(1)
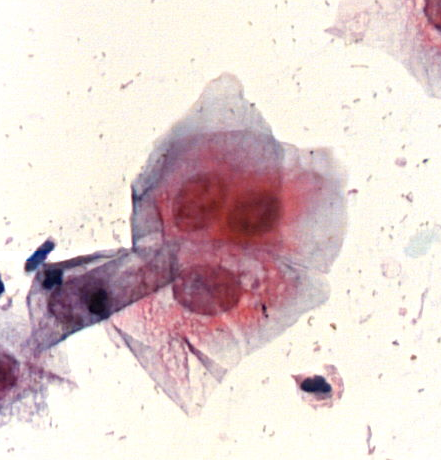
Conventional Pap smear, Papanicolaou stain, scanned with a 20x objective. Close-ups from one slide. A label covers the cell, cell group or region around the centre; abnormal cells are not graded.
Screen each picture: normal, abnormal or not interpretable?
Classified as epithelial cell abnormality.
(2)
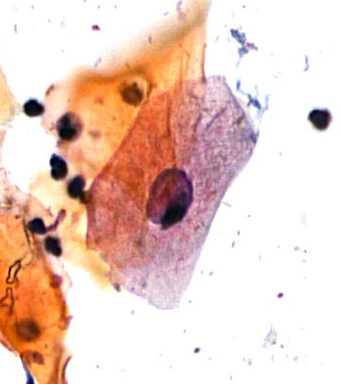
Interpretation: epithelial cell abnormality.
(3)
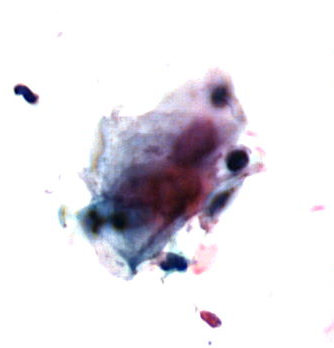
Read as epithelial cell abnormality.
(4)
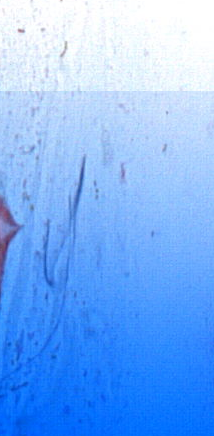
Seen here: not suitable for evaluation.